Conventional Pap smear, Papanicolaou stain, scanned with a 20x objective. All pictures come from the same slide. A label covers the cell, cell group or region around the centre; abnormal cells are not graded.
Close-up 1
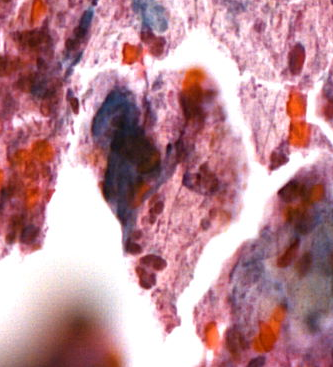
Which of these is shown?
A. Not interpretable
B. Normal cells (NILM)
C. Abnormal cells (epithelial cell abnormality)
A. Not interpretable
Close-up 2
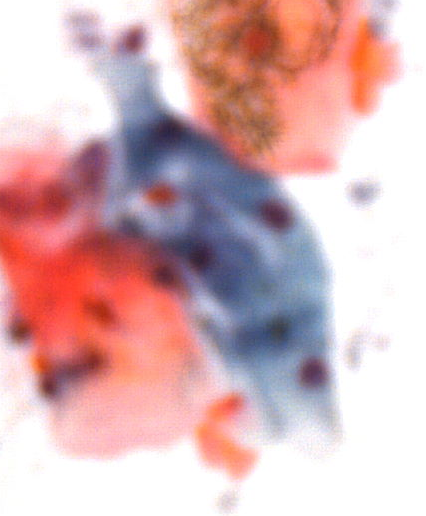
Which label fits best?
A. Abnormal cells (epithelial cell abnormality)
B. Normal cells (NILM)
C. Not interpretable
C. Not interpretable
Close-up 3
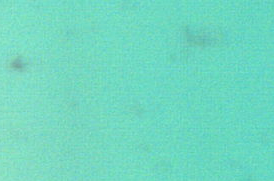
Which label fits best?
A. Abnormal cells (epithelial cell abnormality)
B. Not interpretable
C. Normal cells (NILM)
B. Not interpretable